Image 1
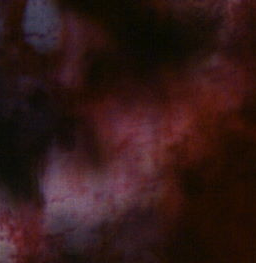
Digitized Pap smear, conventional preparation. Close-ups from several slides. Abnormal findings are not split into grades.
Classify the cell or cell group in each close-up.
Seen here: unsuitable for assessment.
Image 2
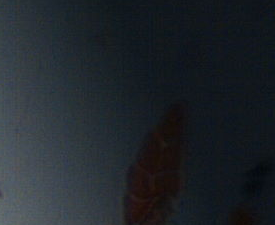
Unsuitable for assessment.
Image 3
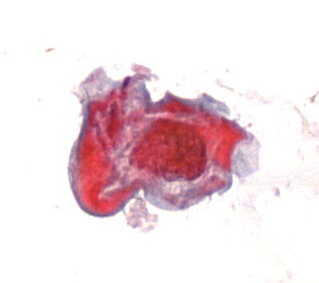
Interpretation: abnormal epithelial cells.
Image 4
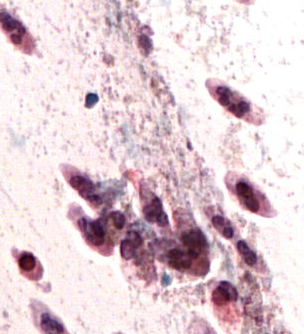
Seen here: unsuitable for assessment.
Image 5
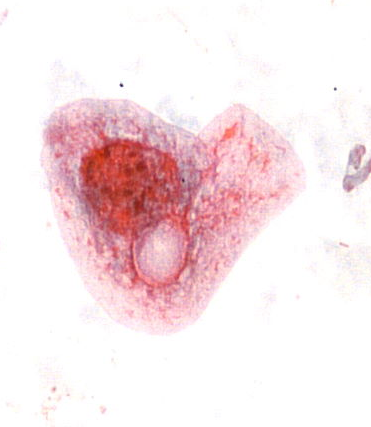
Seen here: abnormal epithelial cells.
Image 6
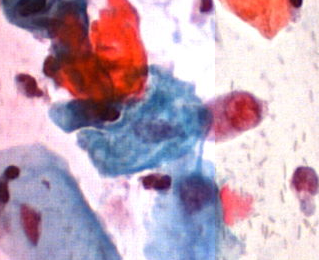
Classified as negative for intraepithelial lesion or malignancy (NILM).